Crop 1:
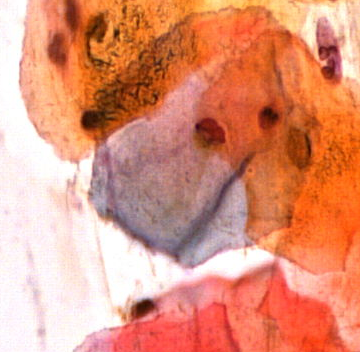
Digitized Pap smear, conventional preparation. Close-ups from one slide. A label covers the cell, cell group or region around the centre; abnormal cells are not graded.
Classified as no epithelial abnormality (NILM).
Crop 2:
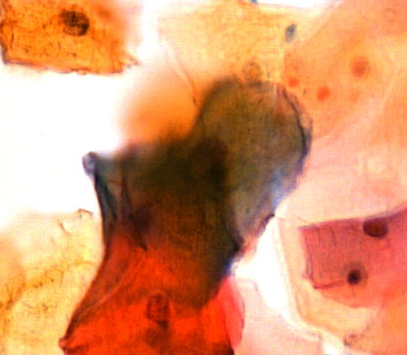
Seen here: no epithelial abnormality (NILM).
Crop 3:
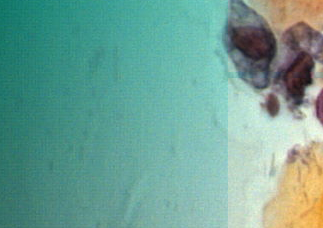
Classified as no epithelial abnormality (NILM).
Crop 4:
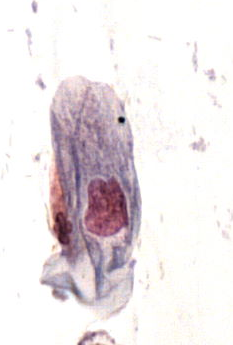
Seen here: abnormal epithelial cells.
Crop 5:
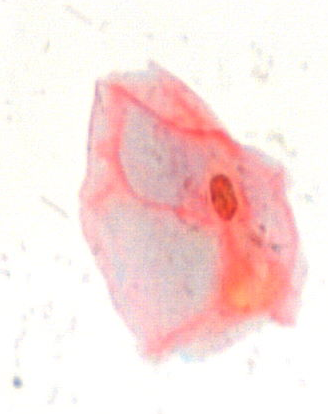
Classified as no epithelial abnormality (NILM).
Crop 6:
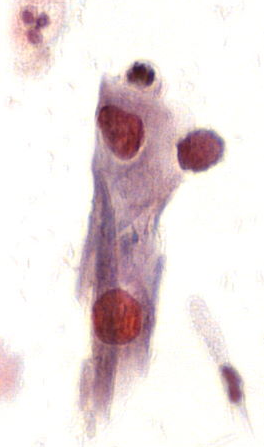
Seen here: abnormal epithelial cells.